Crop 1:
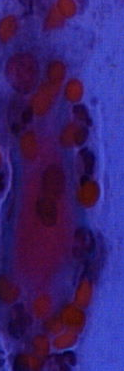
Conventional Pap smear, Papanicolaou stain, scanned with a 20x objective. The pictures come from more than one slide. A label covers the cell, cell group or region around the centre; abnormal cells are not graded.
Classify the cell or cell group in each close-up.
Read as unsuitable for assessment.
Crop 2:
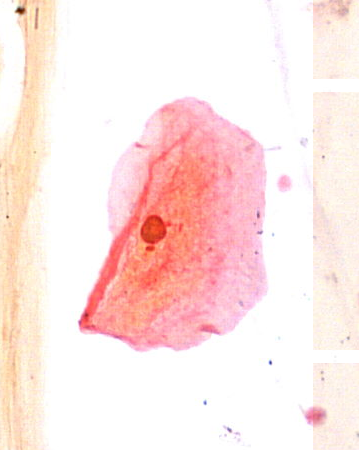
Negative for intraepithelial lesion or malignancy (NILM).
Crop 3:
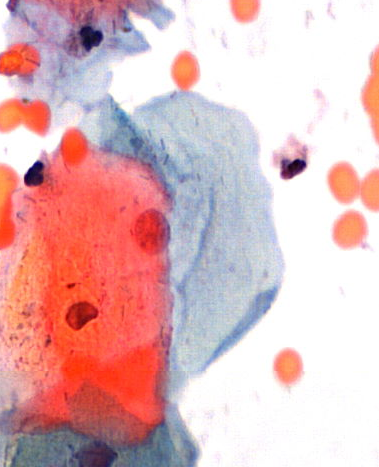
Read as negative for intraepithelial lesion or malignancy (NILM).
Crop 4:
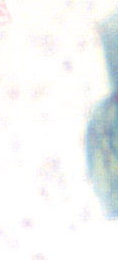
Classified as unsuitable for assessment.
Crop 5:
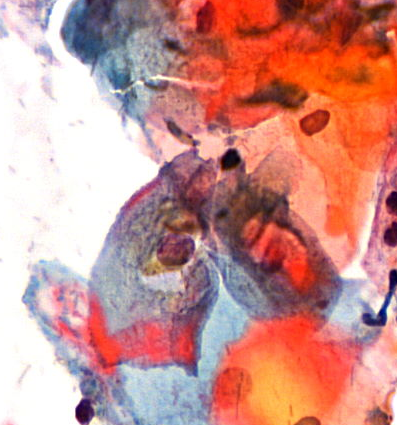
Classified as negative for intraepithelial lesion or malignancy (NILM).
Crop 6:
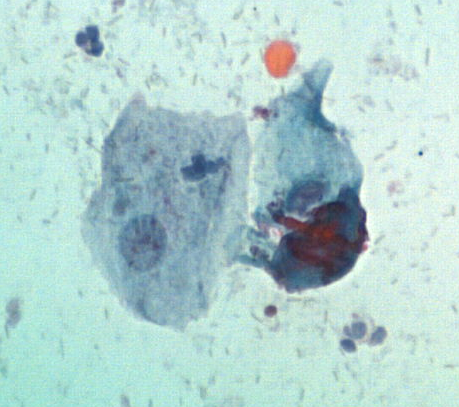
Negative for intraepithelial lesion or malignancy (NILM).
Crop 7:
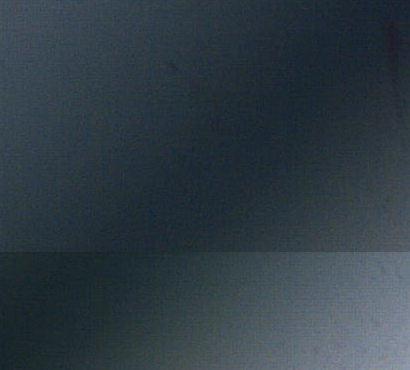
Seen here: unsuitable for assessment.
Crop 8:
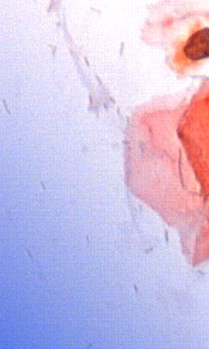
Seen here: unsuitable for assessment.